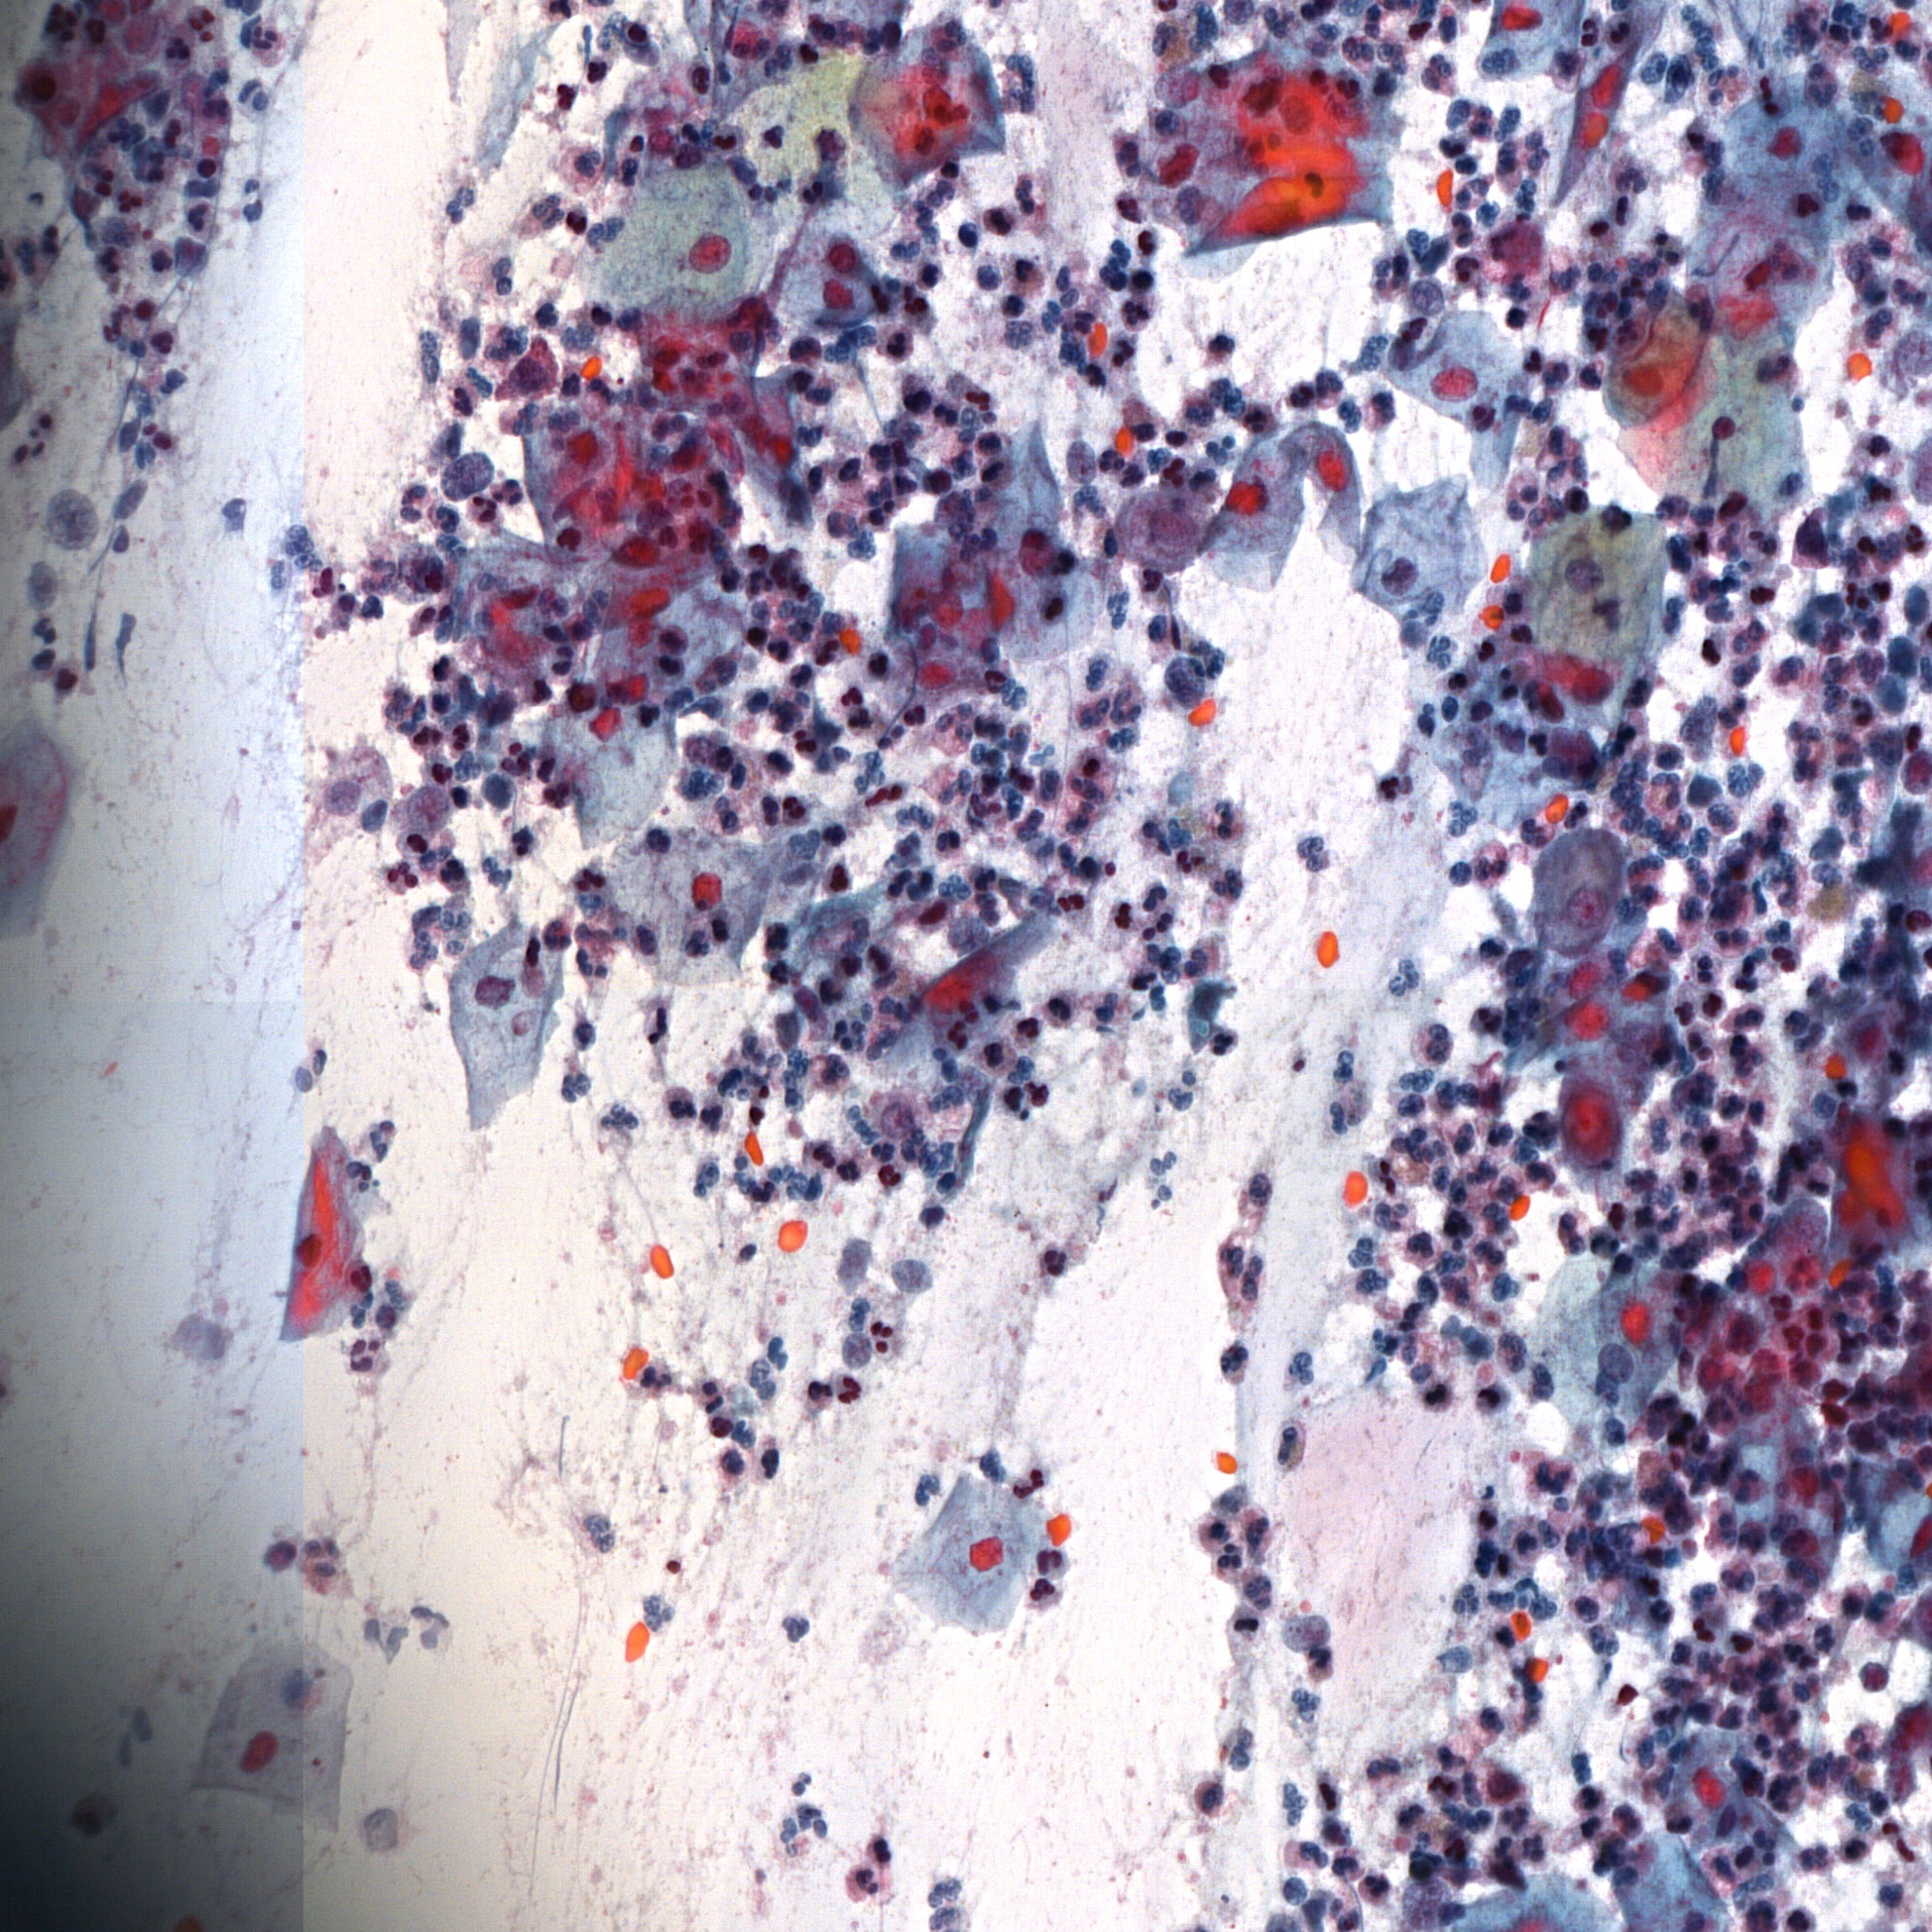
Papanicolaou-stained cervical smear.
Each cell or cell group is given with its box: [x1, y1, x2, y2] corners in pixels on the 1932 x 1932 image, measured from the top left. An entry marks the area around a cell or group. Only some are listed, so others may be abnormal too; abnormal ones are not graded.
- [1125, 0, 1475, 325]: abnormal cells (epithelial cell abnormality)
- [1528, 560, 1742, 770]: not suitable for evaluation